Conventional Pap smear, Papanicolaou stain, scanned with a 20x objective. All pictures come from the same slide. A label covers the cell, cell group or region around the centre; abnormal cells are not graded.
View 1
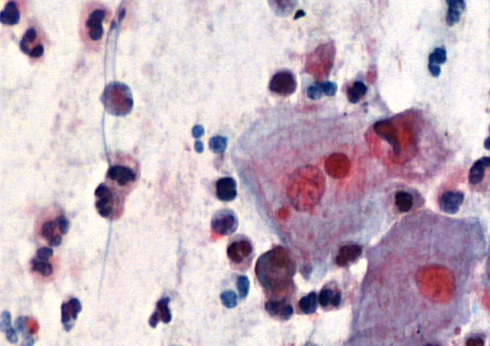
Read as abnormal epithelial cells.
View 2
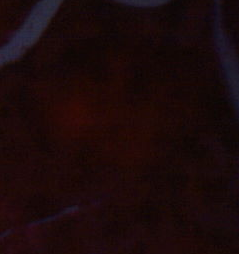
Interpretation: unsuitable for assessment.
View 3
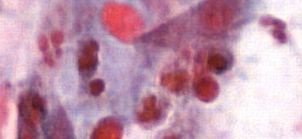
Seen here: unsuitable for assessment.
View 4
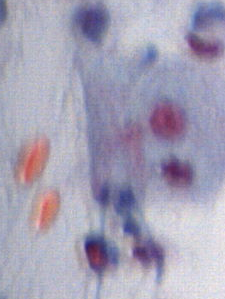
Seen here: unsuitable for assessment.
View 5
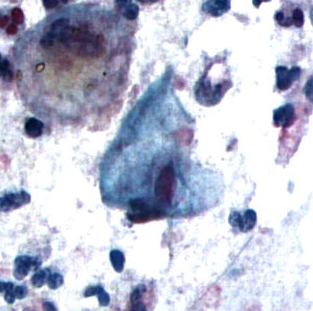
Unsuitable for assessment.
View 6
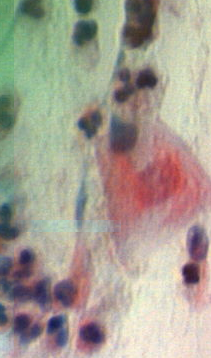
Unsuitable for assessment.
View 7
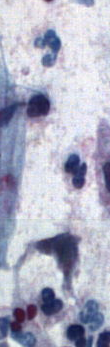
Seen here: unsuitable for assessment.
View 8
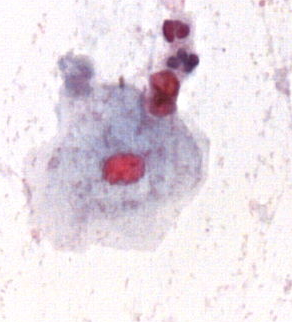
Interpretation: no epithelial abnormality (NILM).